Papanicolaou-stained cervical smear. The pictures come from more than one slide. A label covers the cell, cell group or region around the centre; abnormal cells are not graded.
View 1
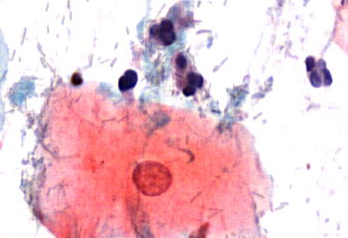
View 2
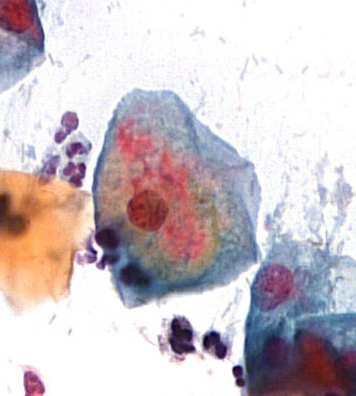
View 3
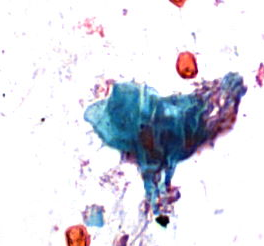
View 1: normal cells (NILM)
View 2: normal cells (NILM)
View 3: not interpretable